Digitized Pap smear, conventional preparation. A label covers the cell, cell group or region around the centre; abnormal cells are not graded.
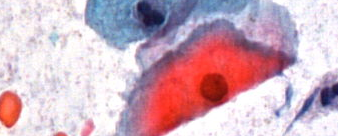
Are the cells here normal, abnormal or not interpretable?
Seen here: no epithelial abnormality (NILM).